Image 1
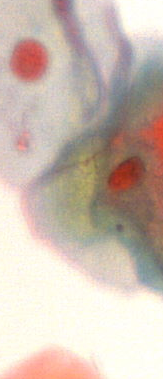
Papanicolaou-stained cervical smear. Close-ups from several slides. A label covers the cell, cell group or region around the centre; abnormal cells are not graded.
Screening result: not interpretable
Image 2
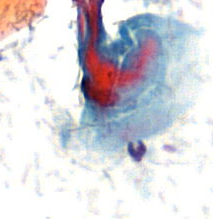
Screening result: not interpretable
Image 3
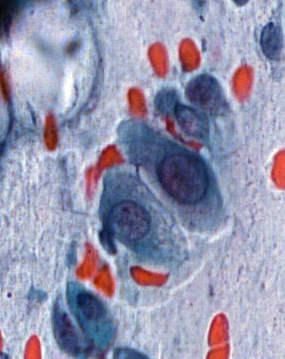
Screening result: negative for intraepithelial lesion or malignancy (NILM)
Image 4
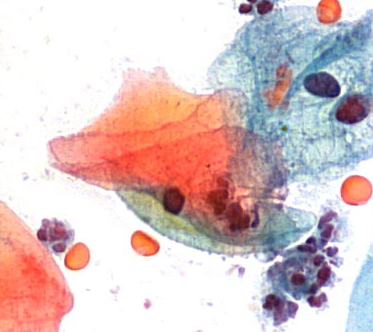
Screening result: negative for intraepithelial lesion or malignancy (NILM)
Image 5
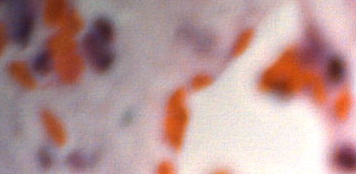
Screening result: not interpretable
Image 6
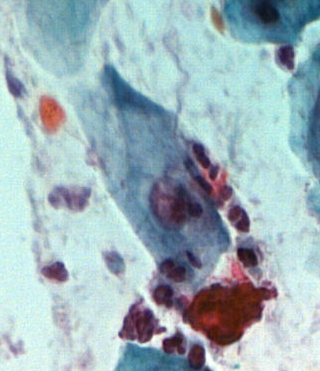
Screening result: abnormal cells (epithelial cell abnormality)